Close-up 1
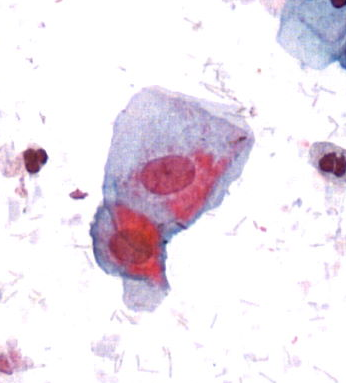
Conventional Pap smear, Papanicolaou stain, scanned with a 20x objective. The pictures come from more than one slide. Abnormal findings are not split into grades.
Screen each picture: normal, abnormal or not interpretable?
No epithelial abnormality (NILM).
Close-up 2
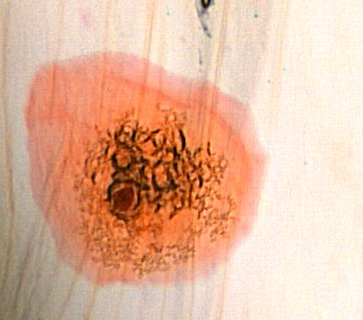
Read as no epithelial abnormality (NILM).